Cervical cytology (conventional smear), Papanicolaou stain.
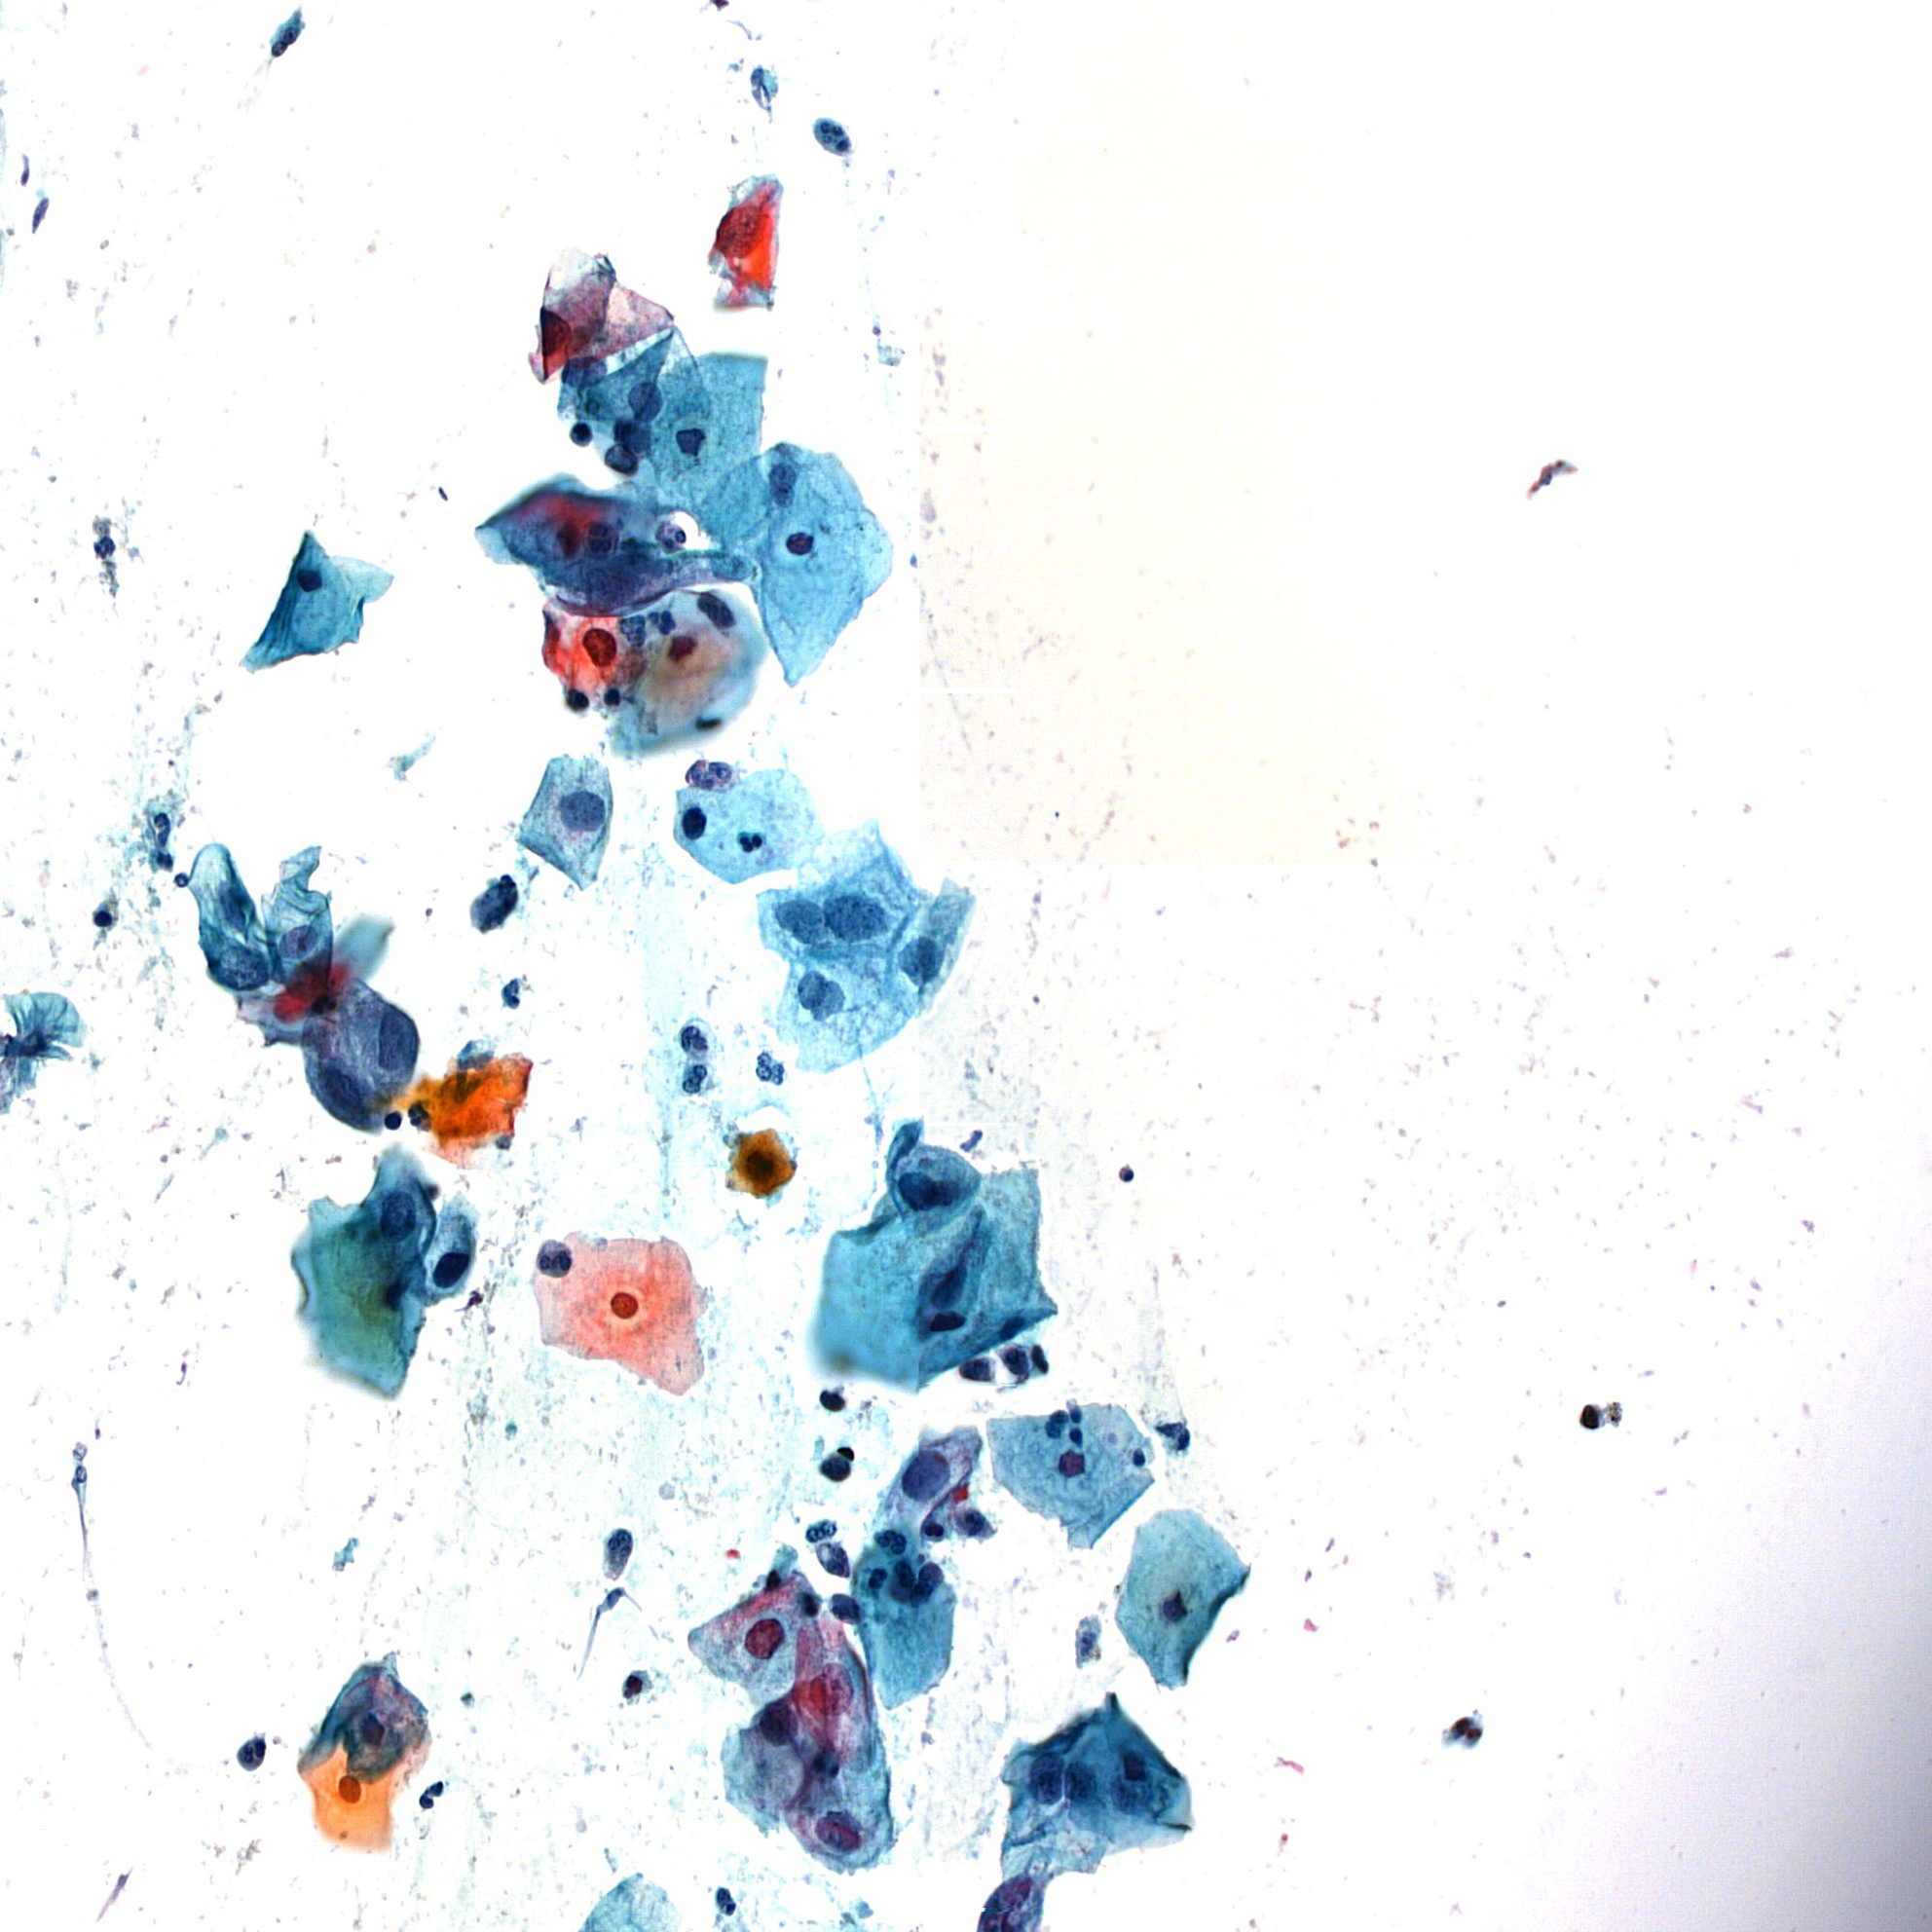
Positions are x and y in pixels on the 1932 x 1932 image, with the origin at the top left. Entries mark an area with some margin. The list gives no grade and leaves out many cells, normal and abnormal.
Epithelial cell abnormality: x=661, y=712; x=569, y=813; x=307, y=999; x=919, y=1267; x=382, y=1279; x=906, y=1614; x=813, y=1771; x=1100, y=1799
No epithelial abnormality (NILM): x=313, y=603; x=620, y=1310; x=1174, y=1595